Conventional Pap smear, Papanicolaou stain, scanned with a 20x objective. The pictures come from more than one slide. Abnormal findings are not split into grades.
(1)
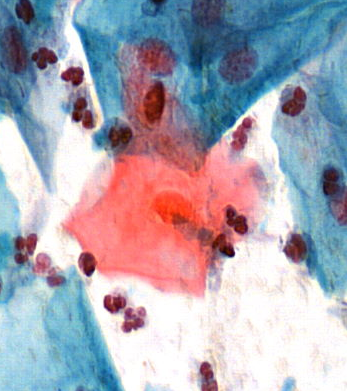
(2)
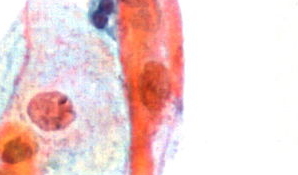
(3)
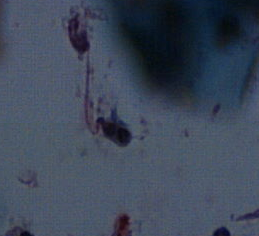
Image 1: normal, NILM
Image 2: abnormal cells (epithelial cell abnormality)
Image 3: not suitable for evaluation